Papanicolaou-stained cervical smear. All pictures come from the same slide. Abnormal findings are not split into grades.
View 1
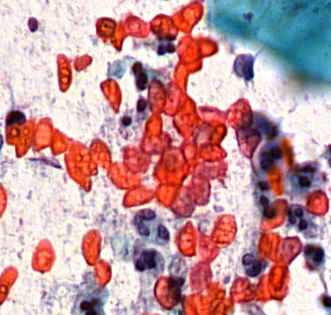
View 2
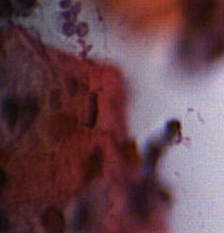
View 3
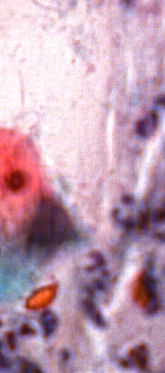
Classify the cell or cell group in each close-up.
View 1: unsuitable for assessment
View 2: unsuitable for assessment
View 3: unsuitable for assessment